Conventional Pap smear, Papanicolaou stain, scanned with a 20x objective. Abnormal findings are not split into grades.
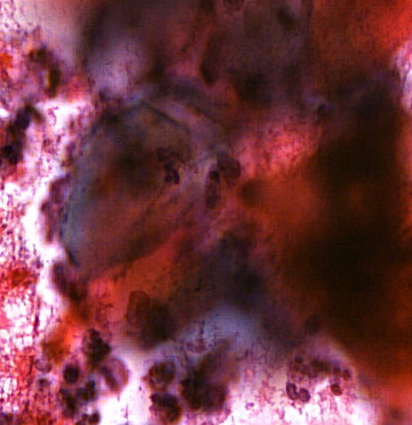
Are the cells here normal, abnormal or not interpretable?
Classified as not suitable for evaluation.